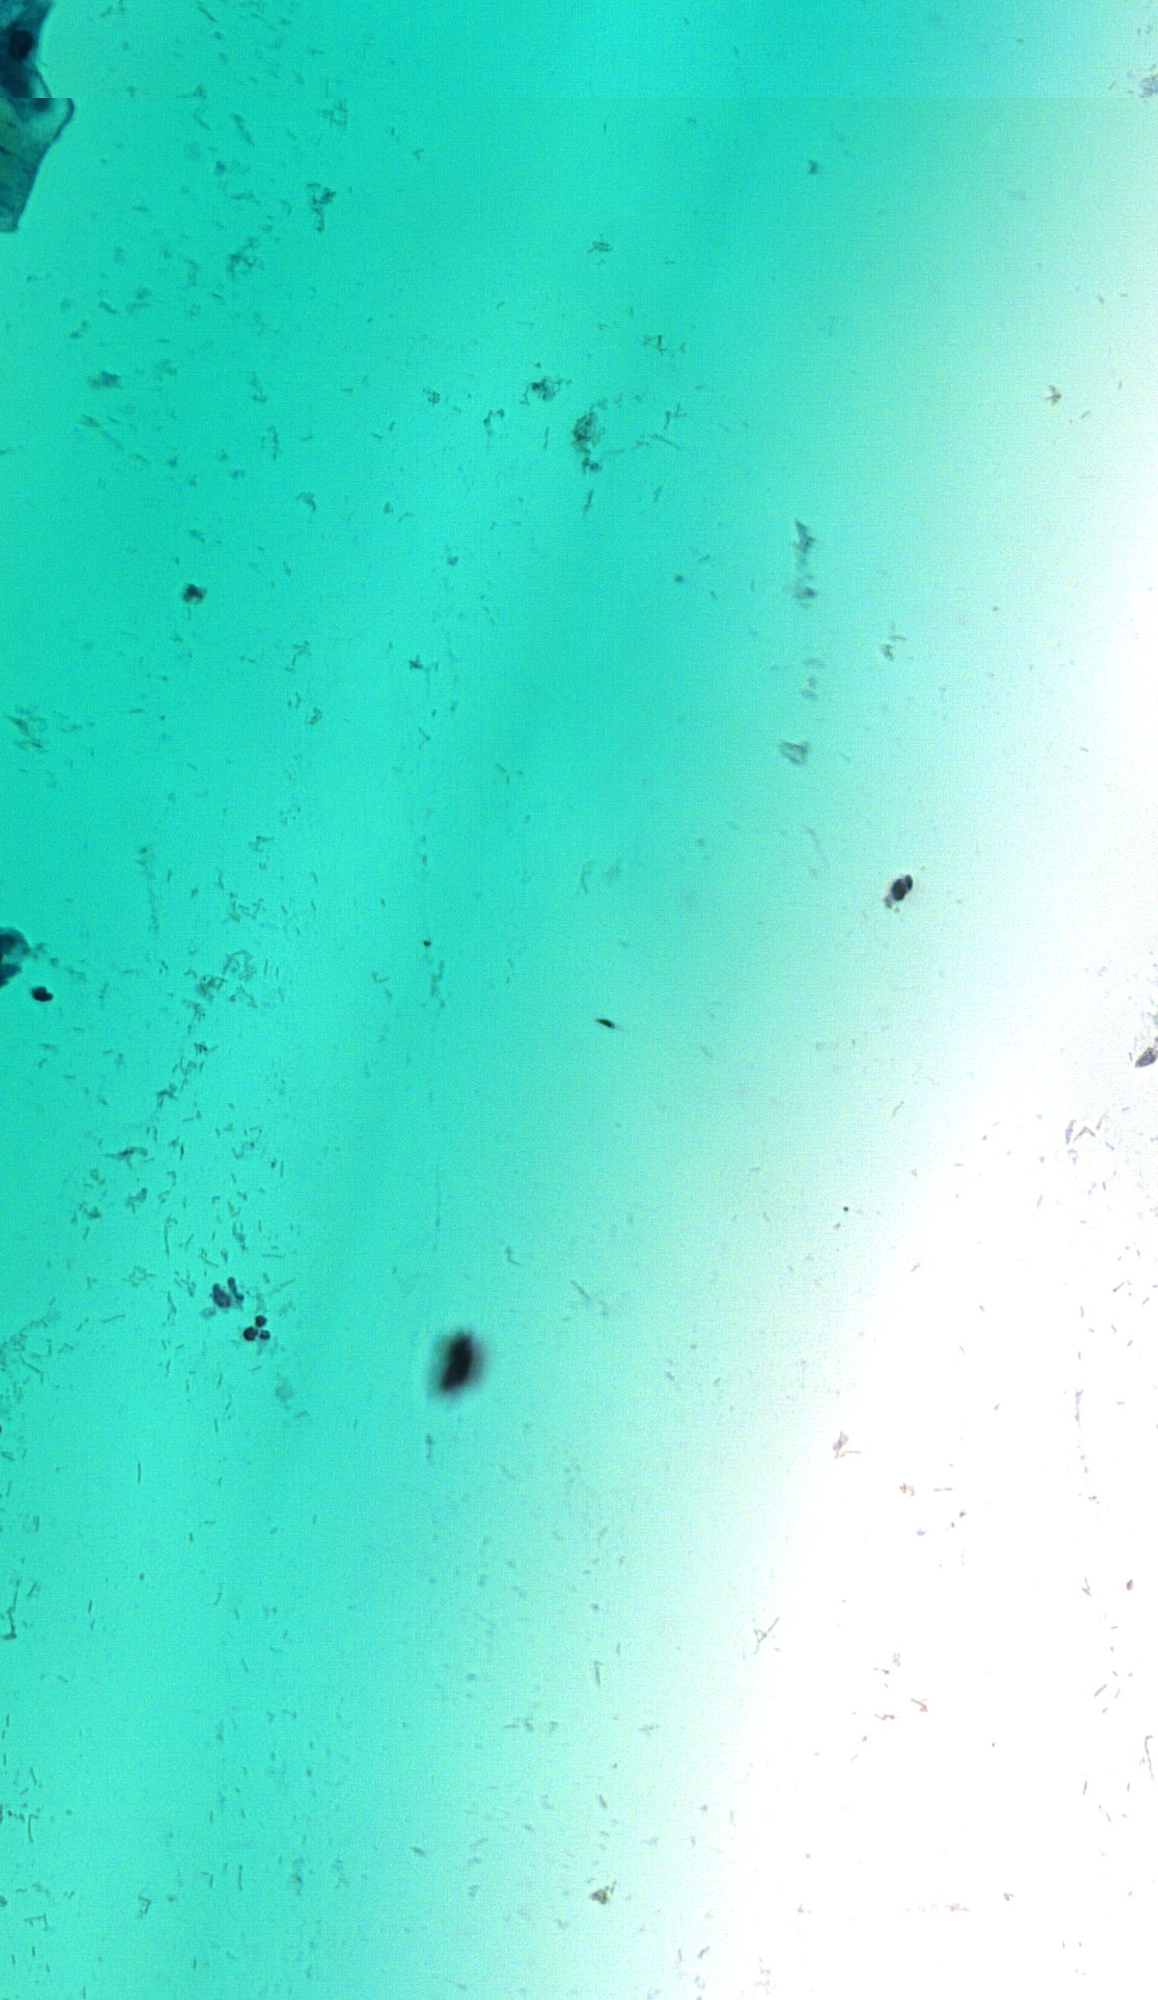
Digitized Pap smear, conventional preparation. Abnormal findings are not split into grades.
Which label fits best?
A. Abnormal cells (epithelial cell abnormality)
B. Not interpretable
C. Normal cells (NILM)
B. Not interpretable